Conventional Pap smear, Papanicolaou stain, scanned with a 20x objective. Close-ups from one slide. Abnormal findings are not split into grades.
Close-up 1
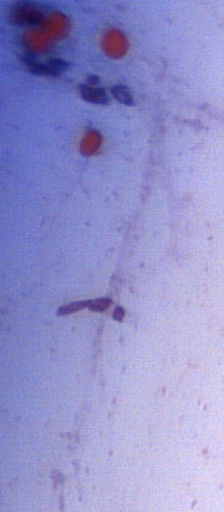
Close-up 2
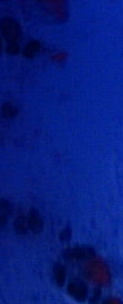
Close-up 1: not interpretable
Close-up 2: not interpretable